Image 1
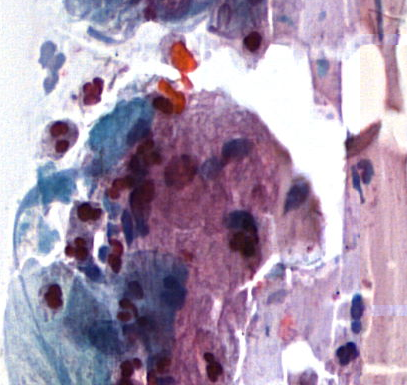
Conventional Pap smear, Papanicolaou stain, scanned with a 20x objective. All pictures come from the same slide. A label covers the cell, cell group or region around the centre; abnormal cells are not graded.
Read as unsuitable for assessment.
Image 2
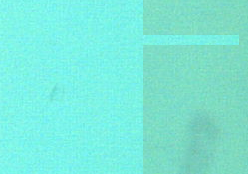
Unsuitable for assessment.
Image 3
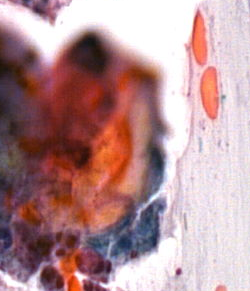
Interpretation: unsuitable for assessment.